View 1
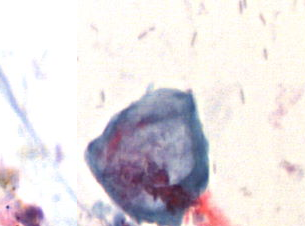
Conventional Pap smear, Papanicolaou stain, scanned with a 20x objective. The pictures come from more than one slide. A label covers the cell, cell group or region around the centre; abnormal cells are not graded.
Seen here: not suitable for evaluation.
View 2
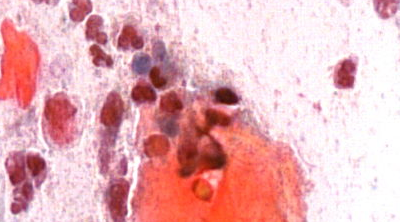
Read as not suitable for evaluation.
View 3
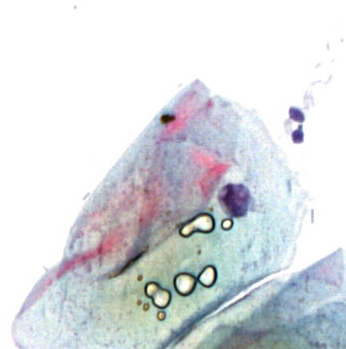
Seen here: not suitable for evaluation.
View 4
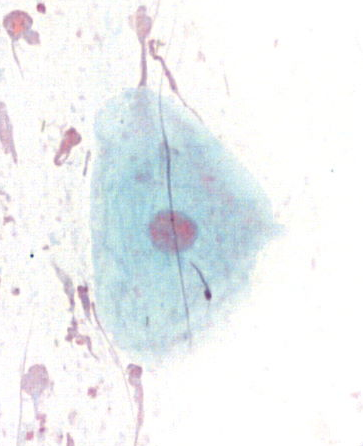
Interpretation: no epithelial abnormality (NILM).
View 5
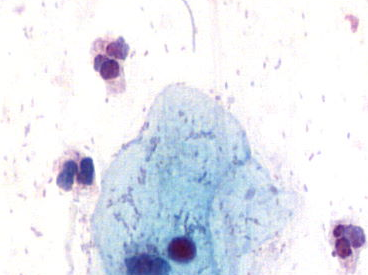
Read as no epithelial abnormality (NILM).
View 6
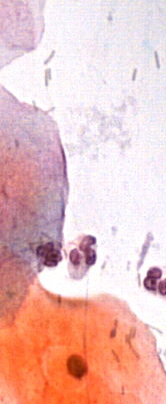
Interpretation: not suitable for evaluation.